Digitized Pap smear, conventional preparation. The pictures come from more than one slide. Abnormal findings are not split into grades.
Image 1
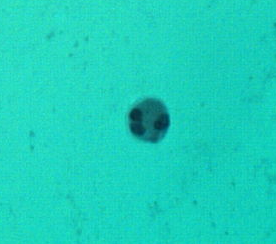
Seen here: not suitable for evaluation.
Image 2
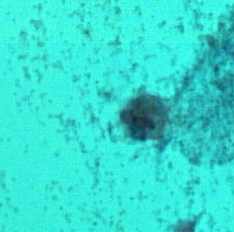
Not suitable for evaluation.
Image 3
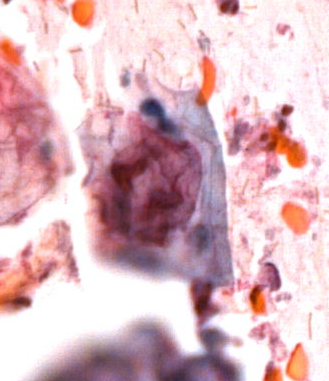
Read as not suitable for evaluation.
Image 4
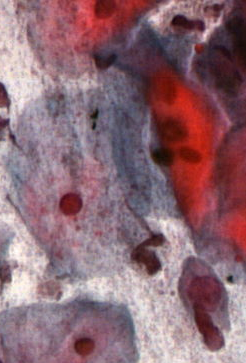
Negative for intraepithelial lesion or malignancy (NILM).
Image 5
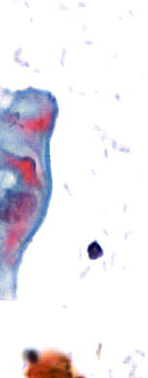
Read as not suitable for evaluation.